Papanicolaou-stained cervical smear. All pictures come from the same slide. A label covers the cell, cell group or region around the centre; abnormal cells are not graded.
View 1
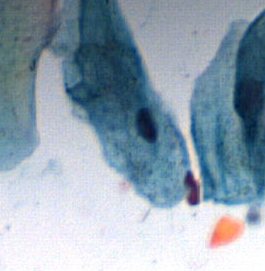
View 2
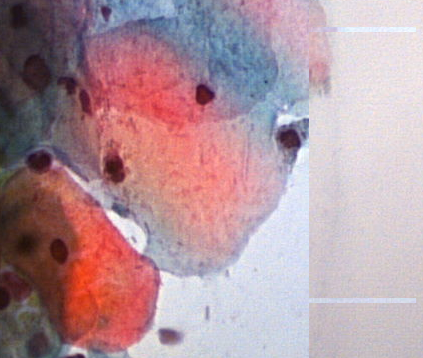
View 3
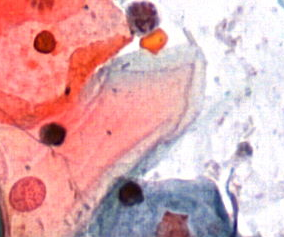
{"view_1": "normal cells (NILM)", "view_2": "normal cells (NILM)", "view_3": "normal cells (NILM)"}